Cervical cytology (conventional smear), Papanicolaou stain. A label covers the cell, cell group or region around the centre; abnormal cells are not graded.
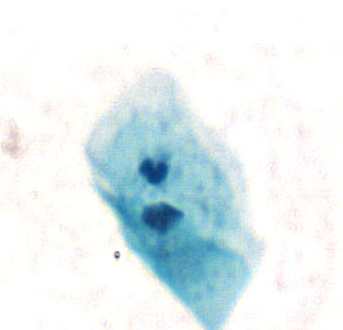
Seen here: normal cells (NILM).